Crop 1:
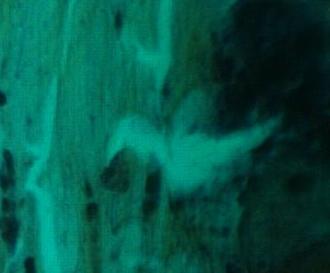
Papanicolaou-stained cervical smear.
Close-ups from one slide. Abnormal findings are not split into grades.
Classified as not suitable for evaluation.
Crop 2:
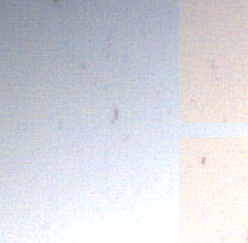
Interpretation: not suitable for evaluation.
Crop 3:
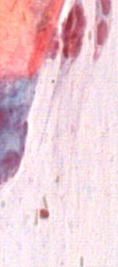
Classified as not suitable for evaluation.